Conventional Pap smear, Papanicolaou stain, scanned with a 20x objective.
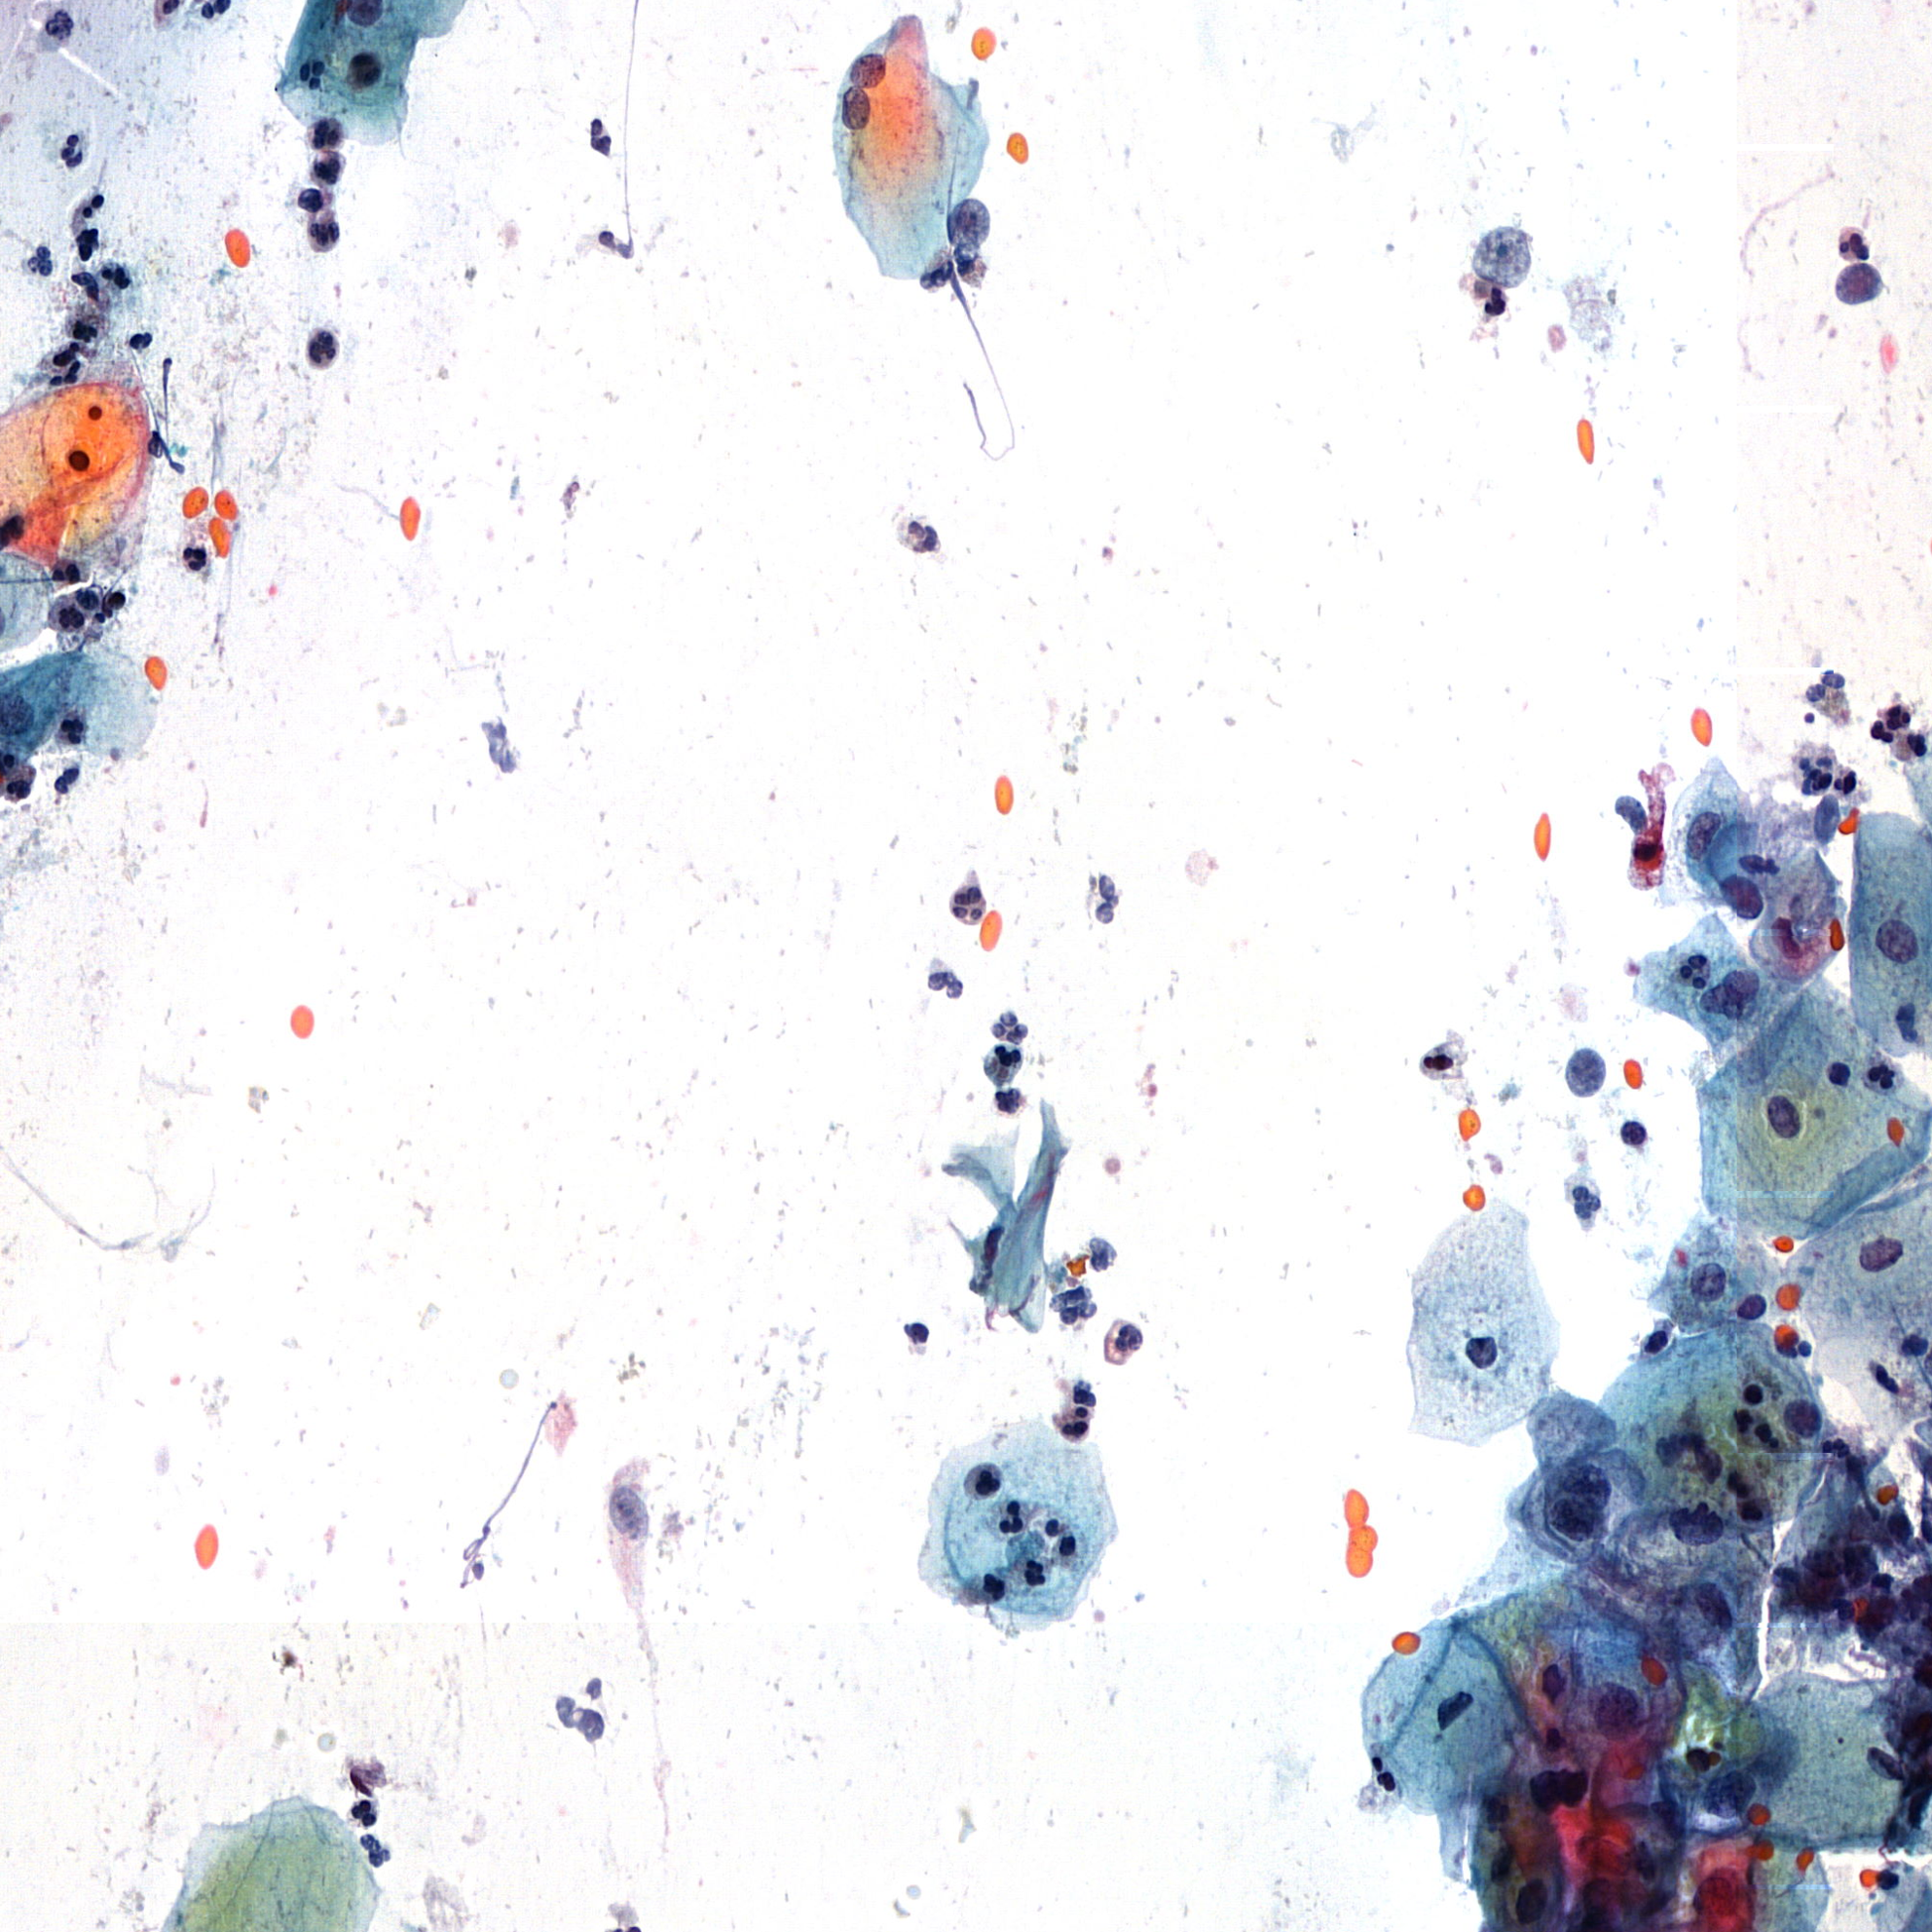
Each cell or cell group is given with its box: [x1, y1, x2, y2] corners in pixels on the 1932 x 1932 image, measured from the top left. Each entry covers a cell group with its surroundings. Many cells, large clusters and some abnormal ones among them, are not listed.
Abnormal epithelial cells at [742, 0, 1075, 374]
Abnormal epithelial cells at [1588, 1595, 1932, 1932]